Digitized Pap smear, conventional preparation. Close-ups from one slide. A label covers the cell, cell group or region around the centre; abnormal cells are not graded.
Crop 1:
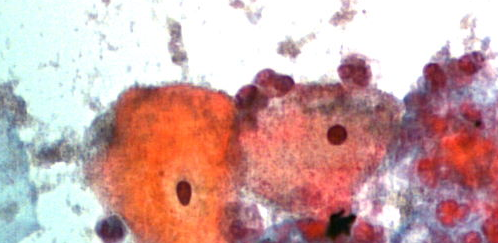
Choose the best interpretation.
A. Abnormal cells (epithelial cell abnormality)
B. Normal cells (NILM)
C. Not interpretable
B. Normal cells (NILM)
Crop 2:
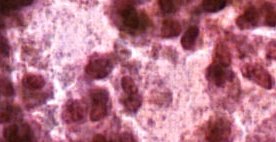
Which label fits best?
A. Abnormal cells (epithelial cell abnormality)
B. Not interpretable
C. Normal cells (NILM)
B. Not interpretable